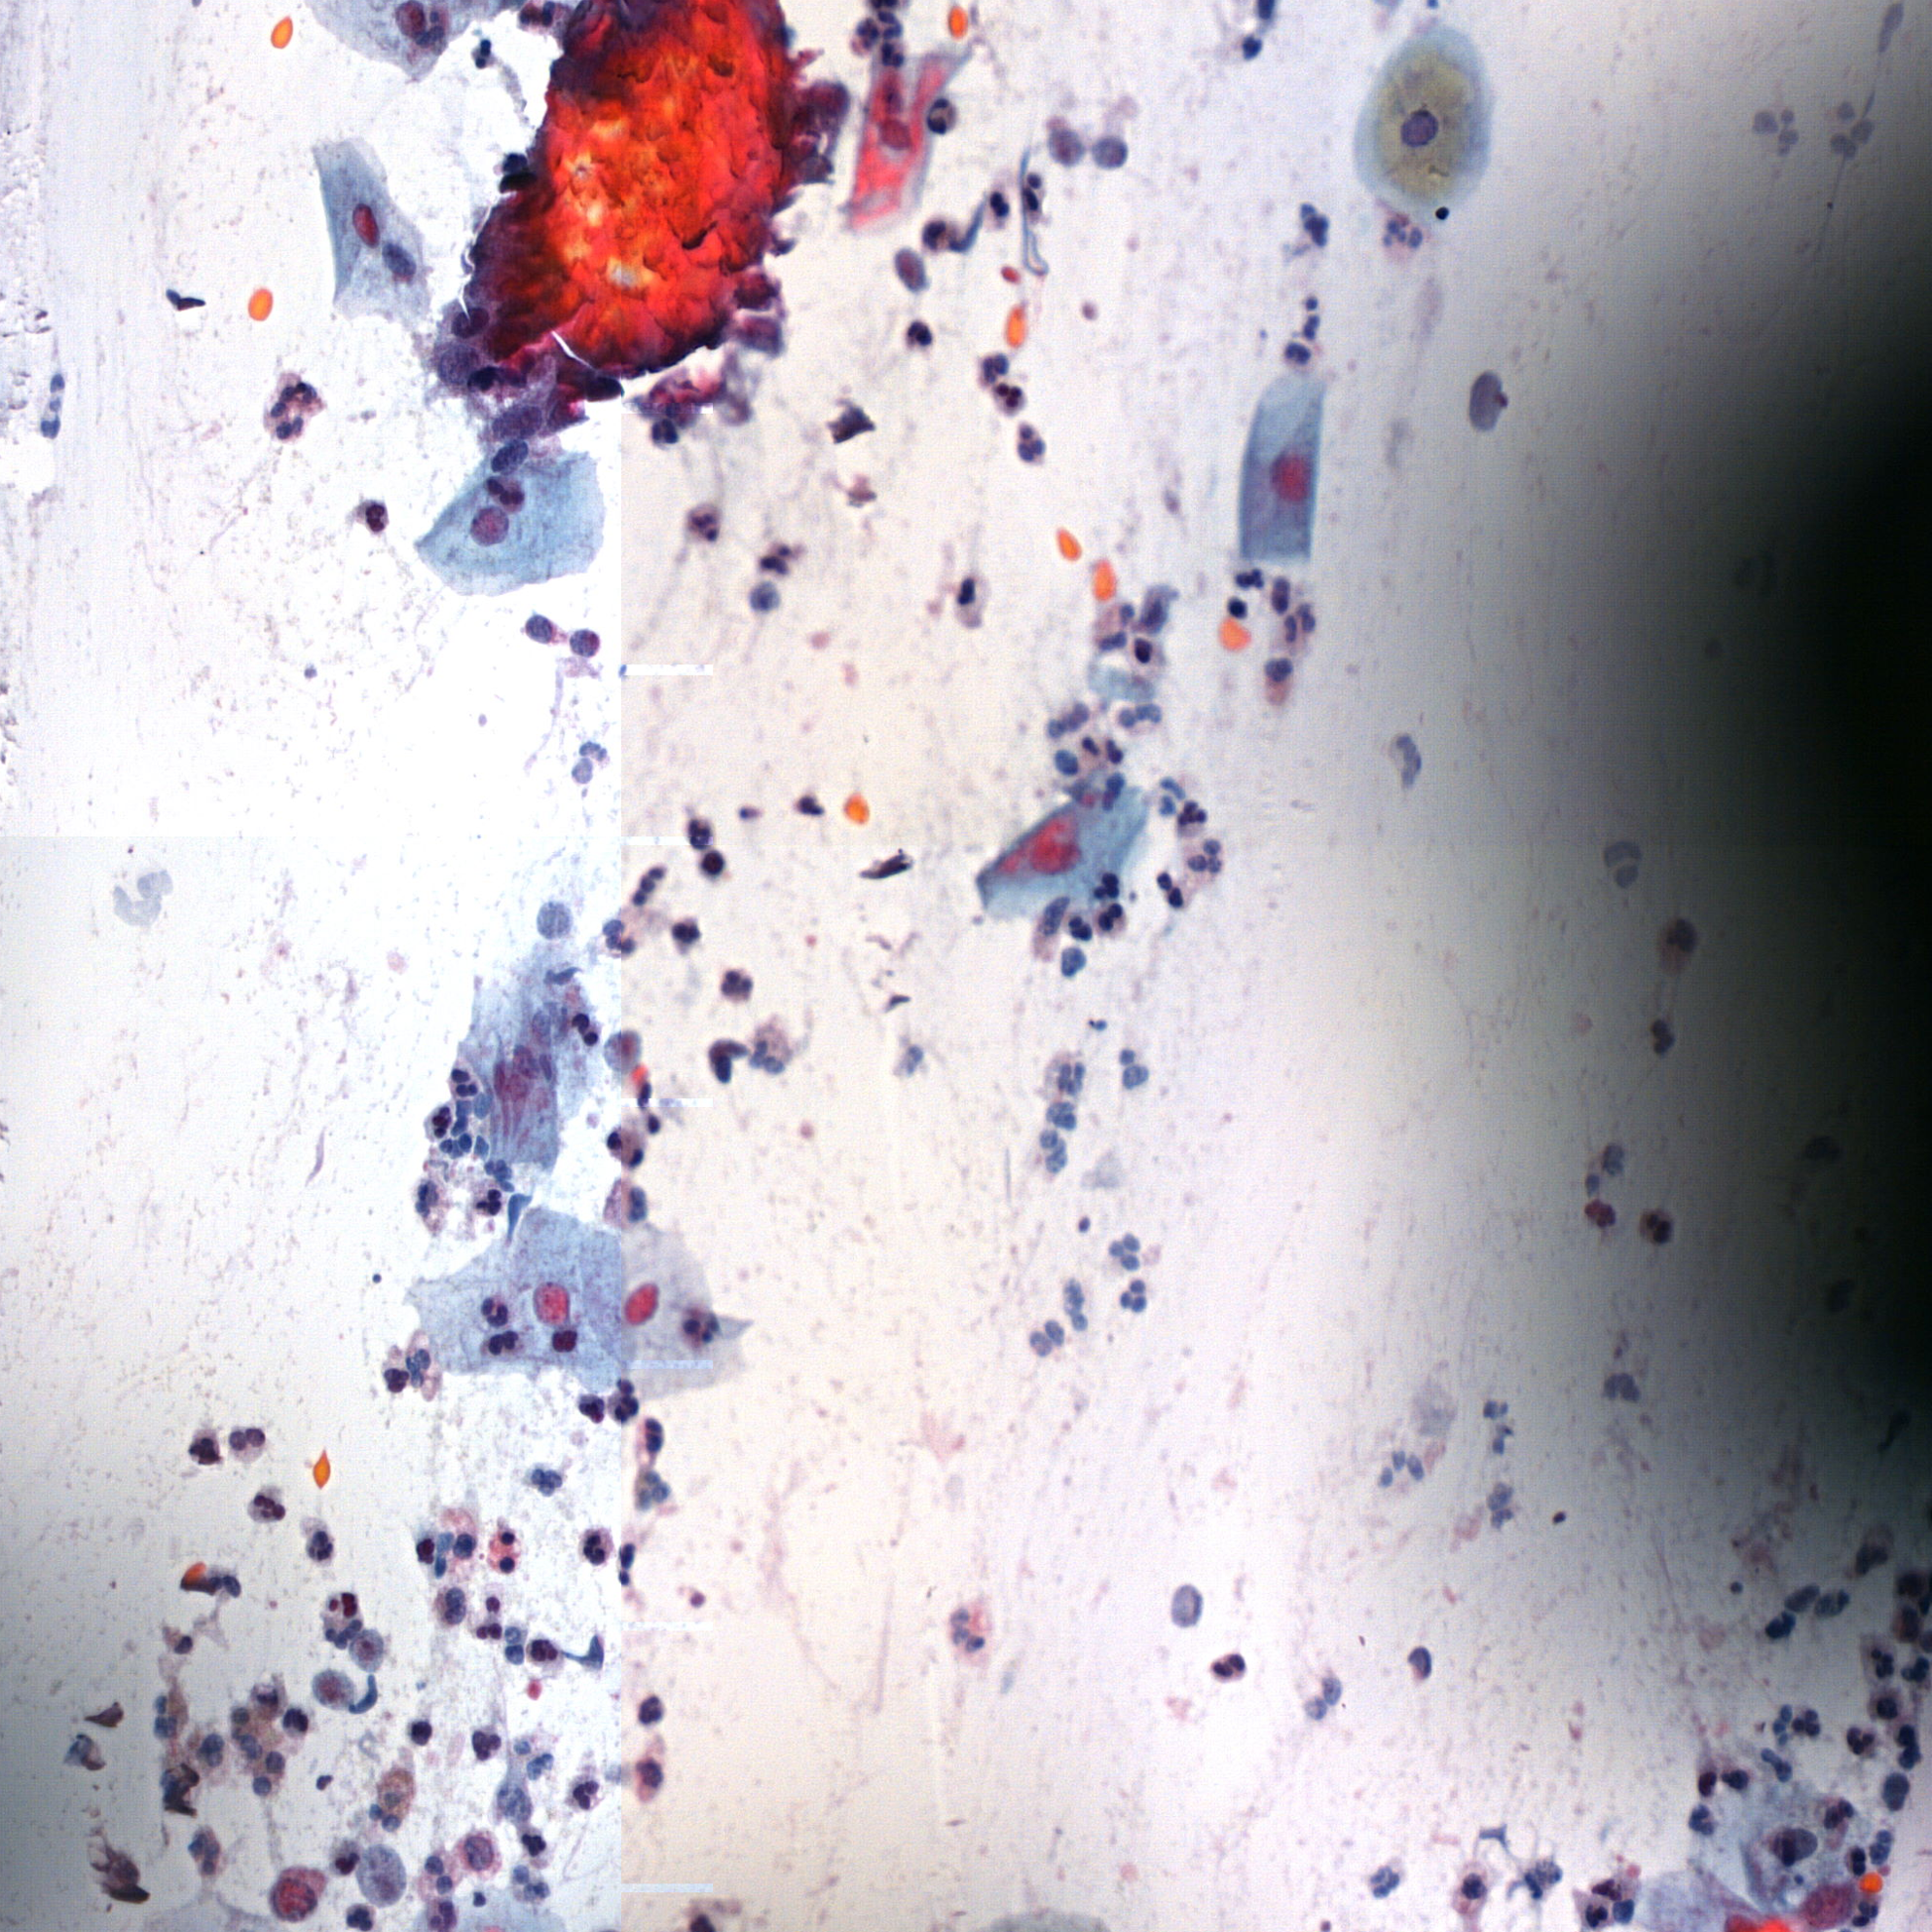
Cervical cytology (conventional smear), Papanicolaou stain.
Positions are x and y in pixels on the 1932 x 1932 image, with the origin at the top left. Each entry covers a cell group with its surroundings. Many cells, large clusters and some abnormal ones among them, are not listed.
Not interpretable at x=396, y=28
Normal cells (NILM) at x=906, y=94
Not interpretable at x=664, y=215
Normal cells (NILM) at x=379, y=247
Normal cells (NILM) at x=511, y=492
Abnormal epithelial cells at x=1101, y=845
Normal cells (NILM) at x=523, y=1060